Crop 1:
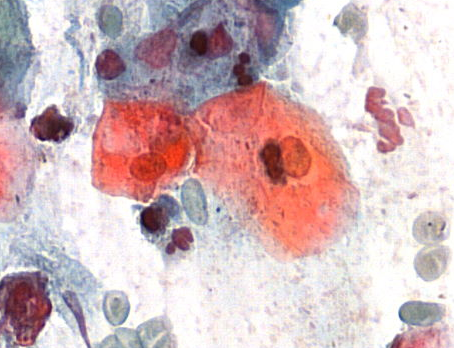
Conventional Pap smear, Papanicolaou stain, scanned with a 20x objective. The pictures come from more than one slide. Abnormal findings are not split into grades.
Screening result: normal cells (NILM)
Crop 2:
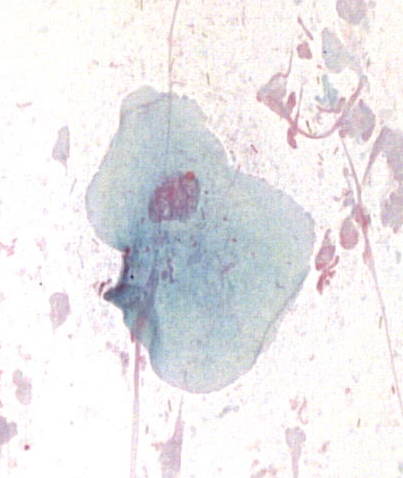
Screening result: abnormal epithelial cells
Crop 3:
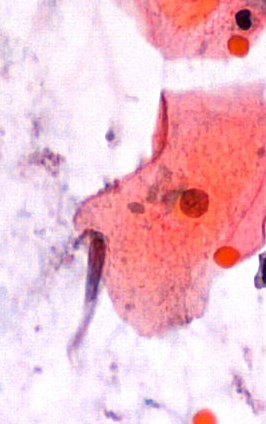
Screening result: normal cells (NILM)
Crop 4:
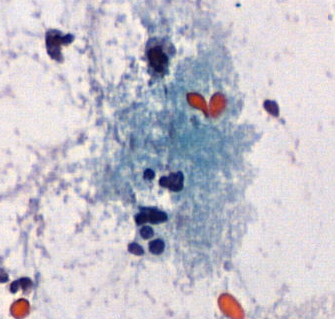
Screening result: not interpretable
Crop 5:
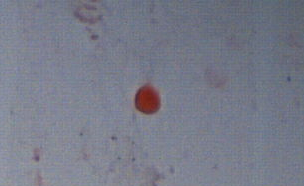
Screening result: not interpretable
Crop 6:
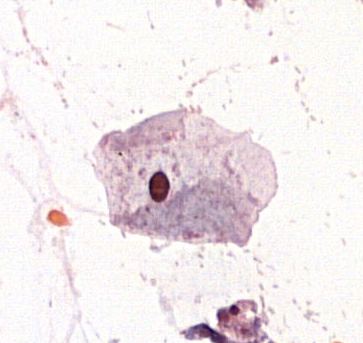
Screening result: normal cells (NILM)
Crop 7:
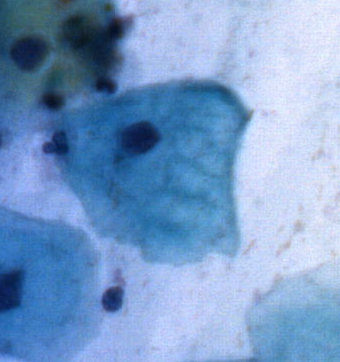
Screening result: normal cells (NILM)
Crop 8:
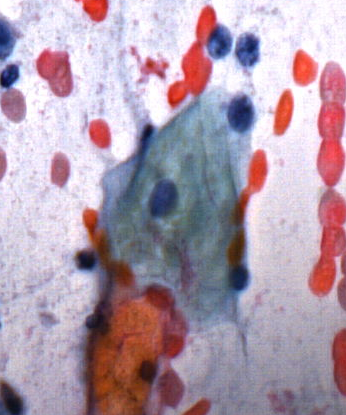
Screening result: normal cells (NILM)